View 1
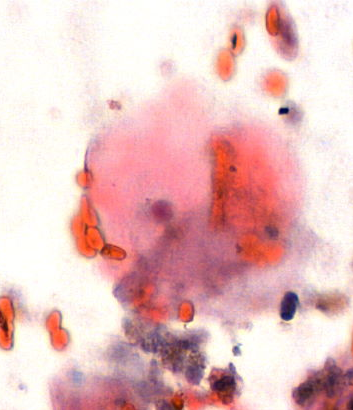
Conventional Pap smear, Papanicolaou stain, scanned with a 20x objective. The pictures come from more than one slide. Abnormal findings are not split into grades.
Screening result: unsuitable for assessment
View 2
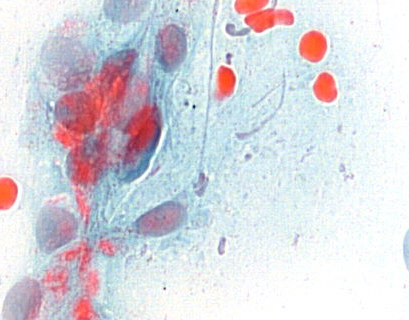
Screening result: normal, NILM
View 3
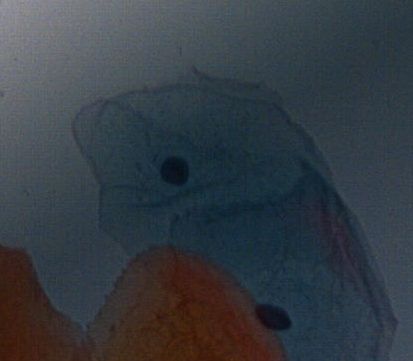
Screening result: normal, NILM